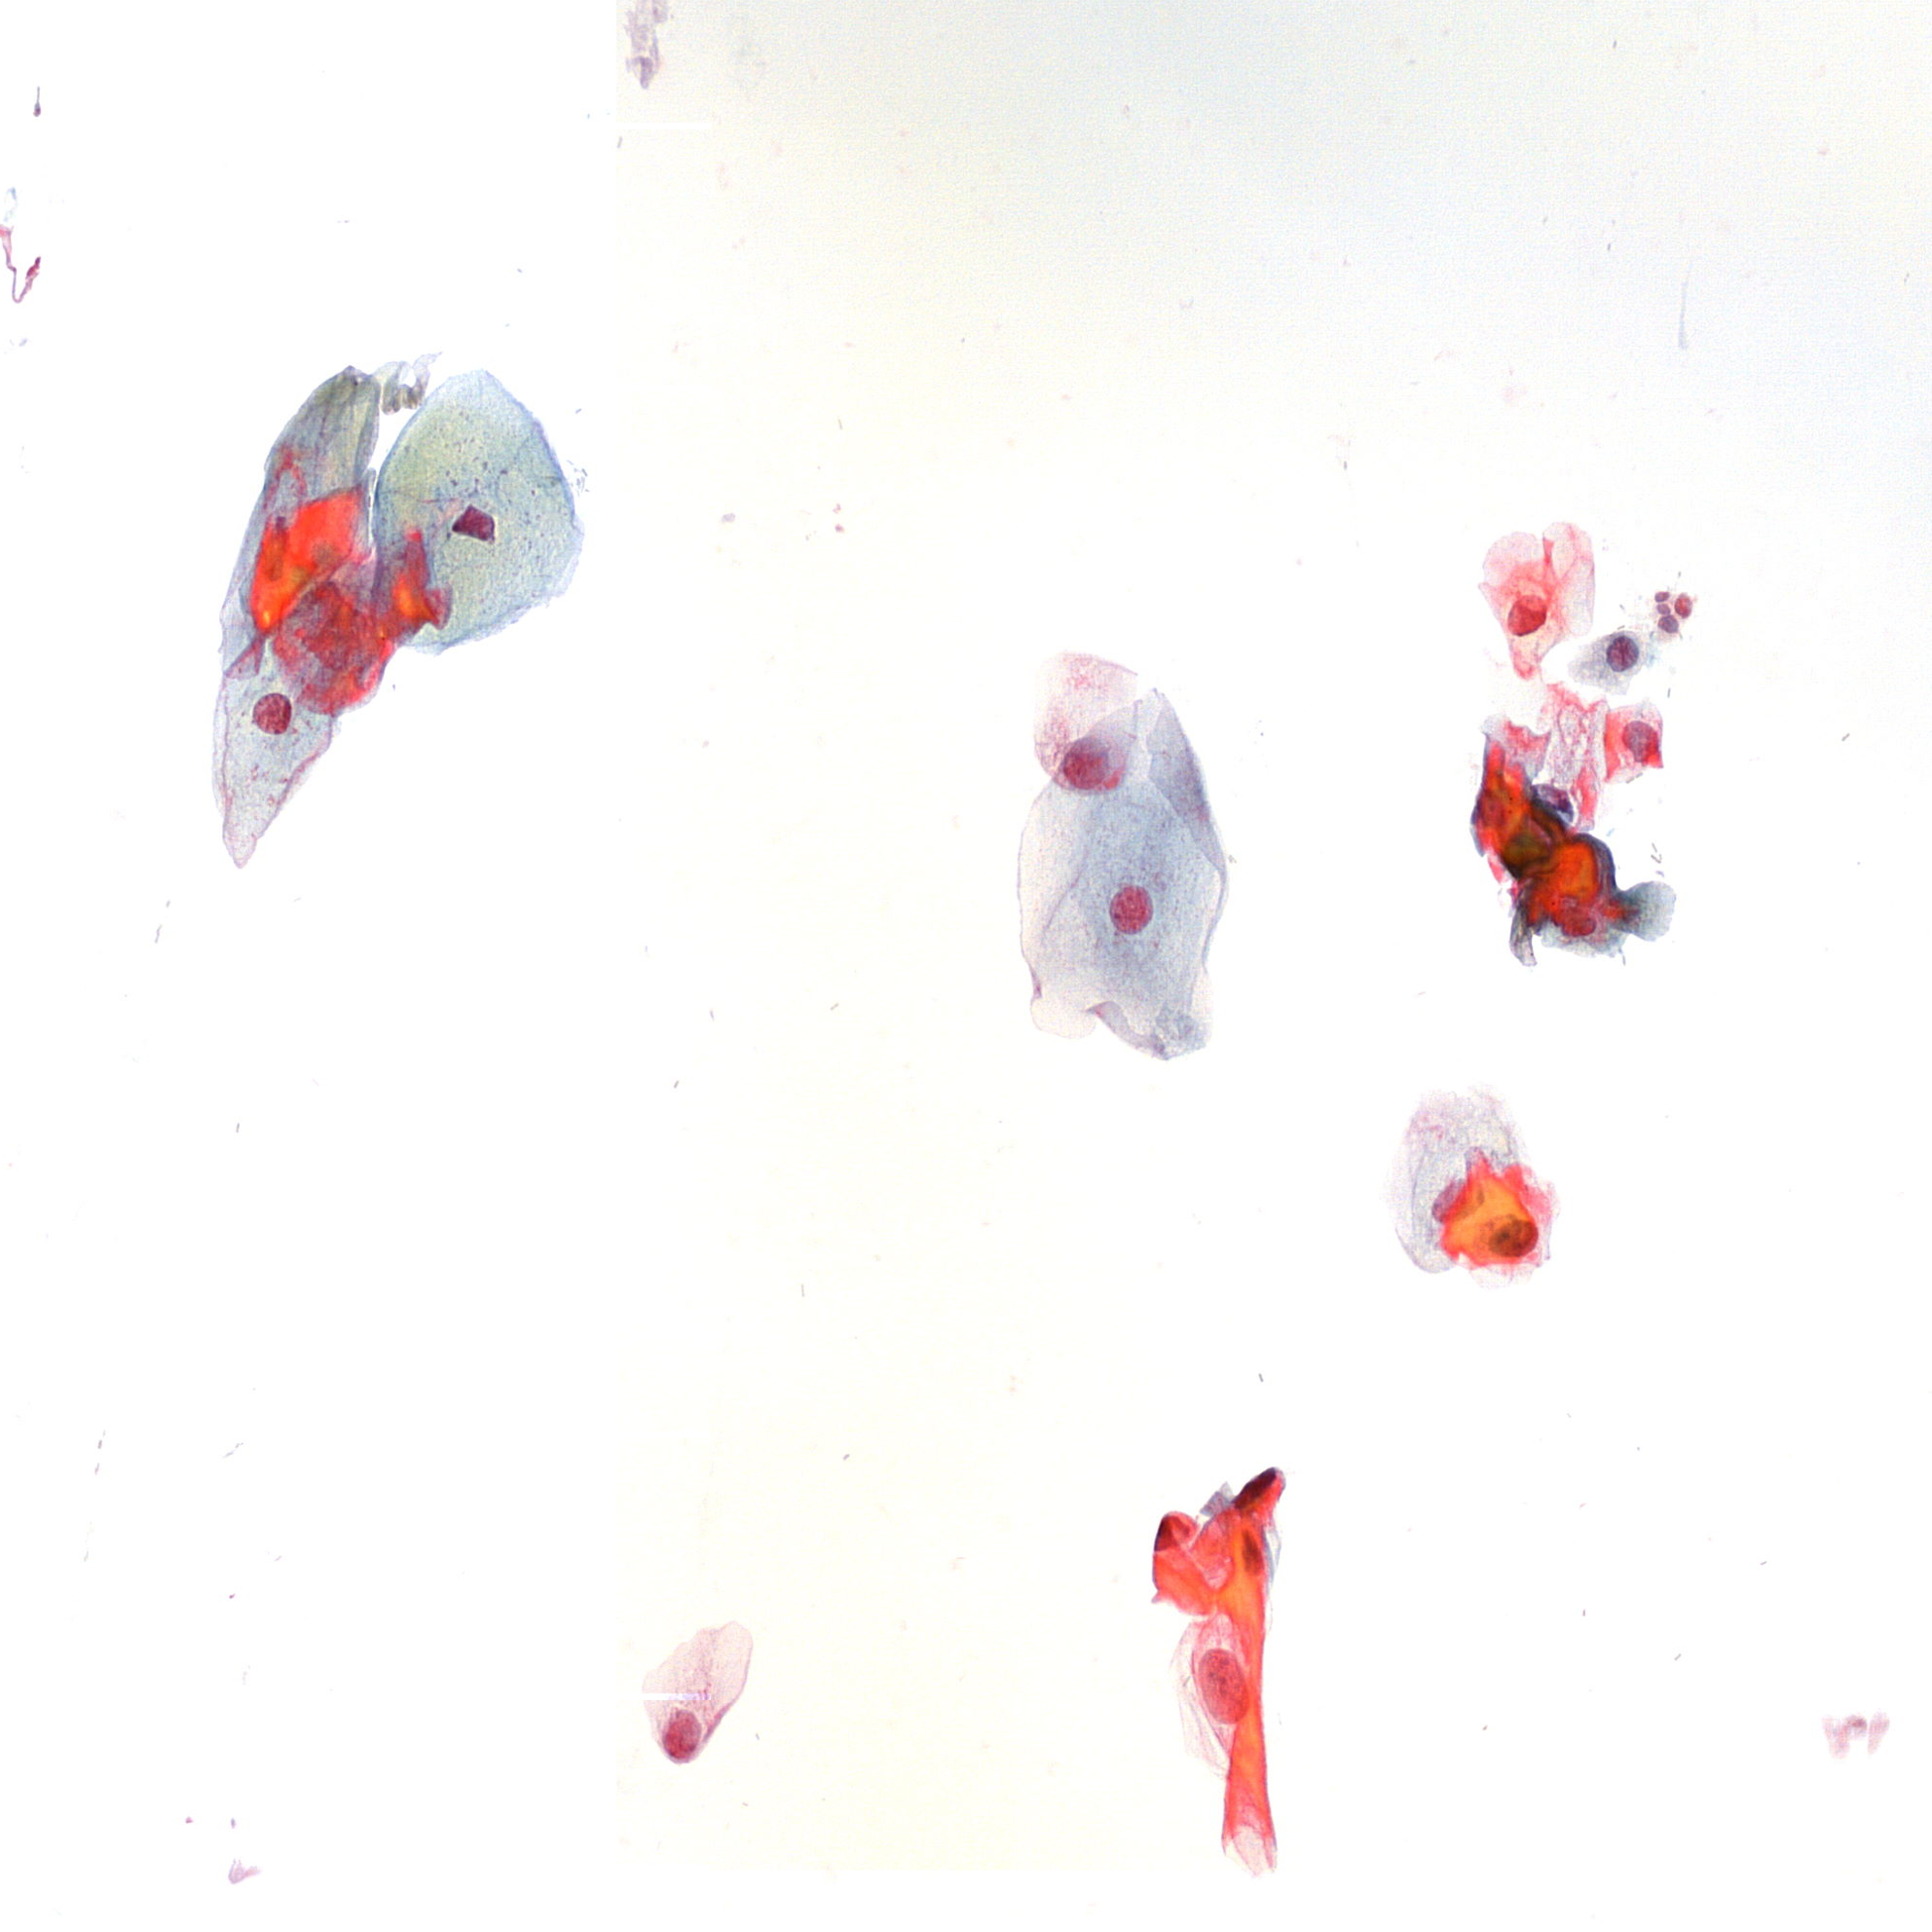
Digitized Pap smear, conventional preparation.
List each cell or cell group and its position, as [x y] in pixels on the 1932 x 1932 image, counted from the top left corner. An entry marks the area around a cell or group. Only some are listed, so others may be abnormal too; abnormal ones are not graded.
Epithelial cell abnormality: [1489 1212]
Normal cells (NILM): [333 595]; [1096 730]